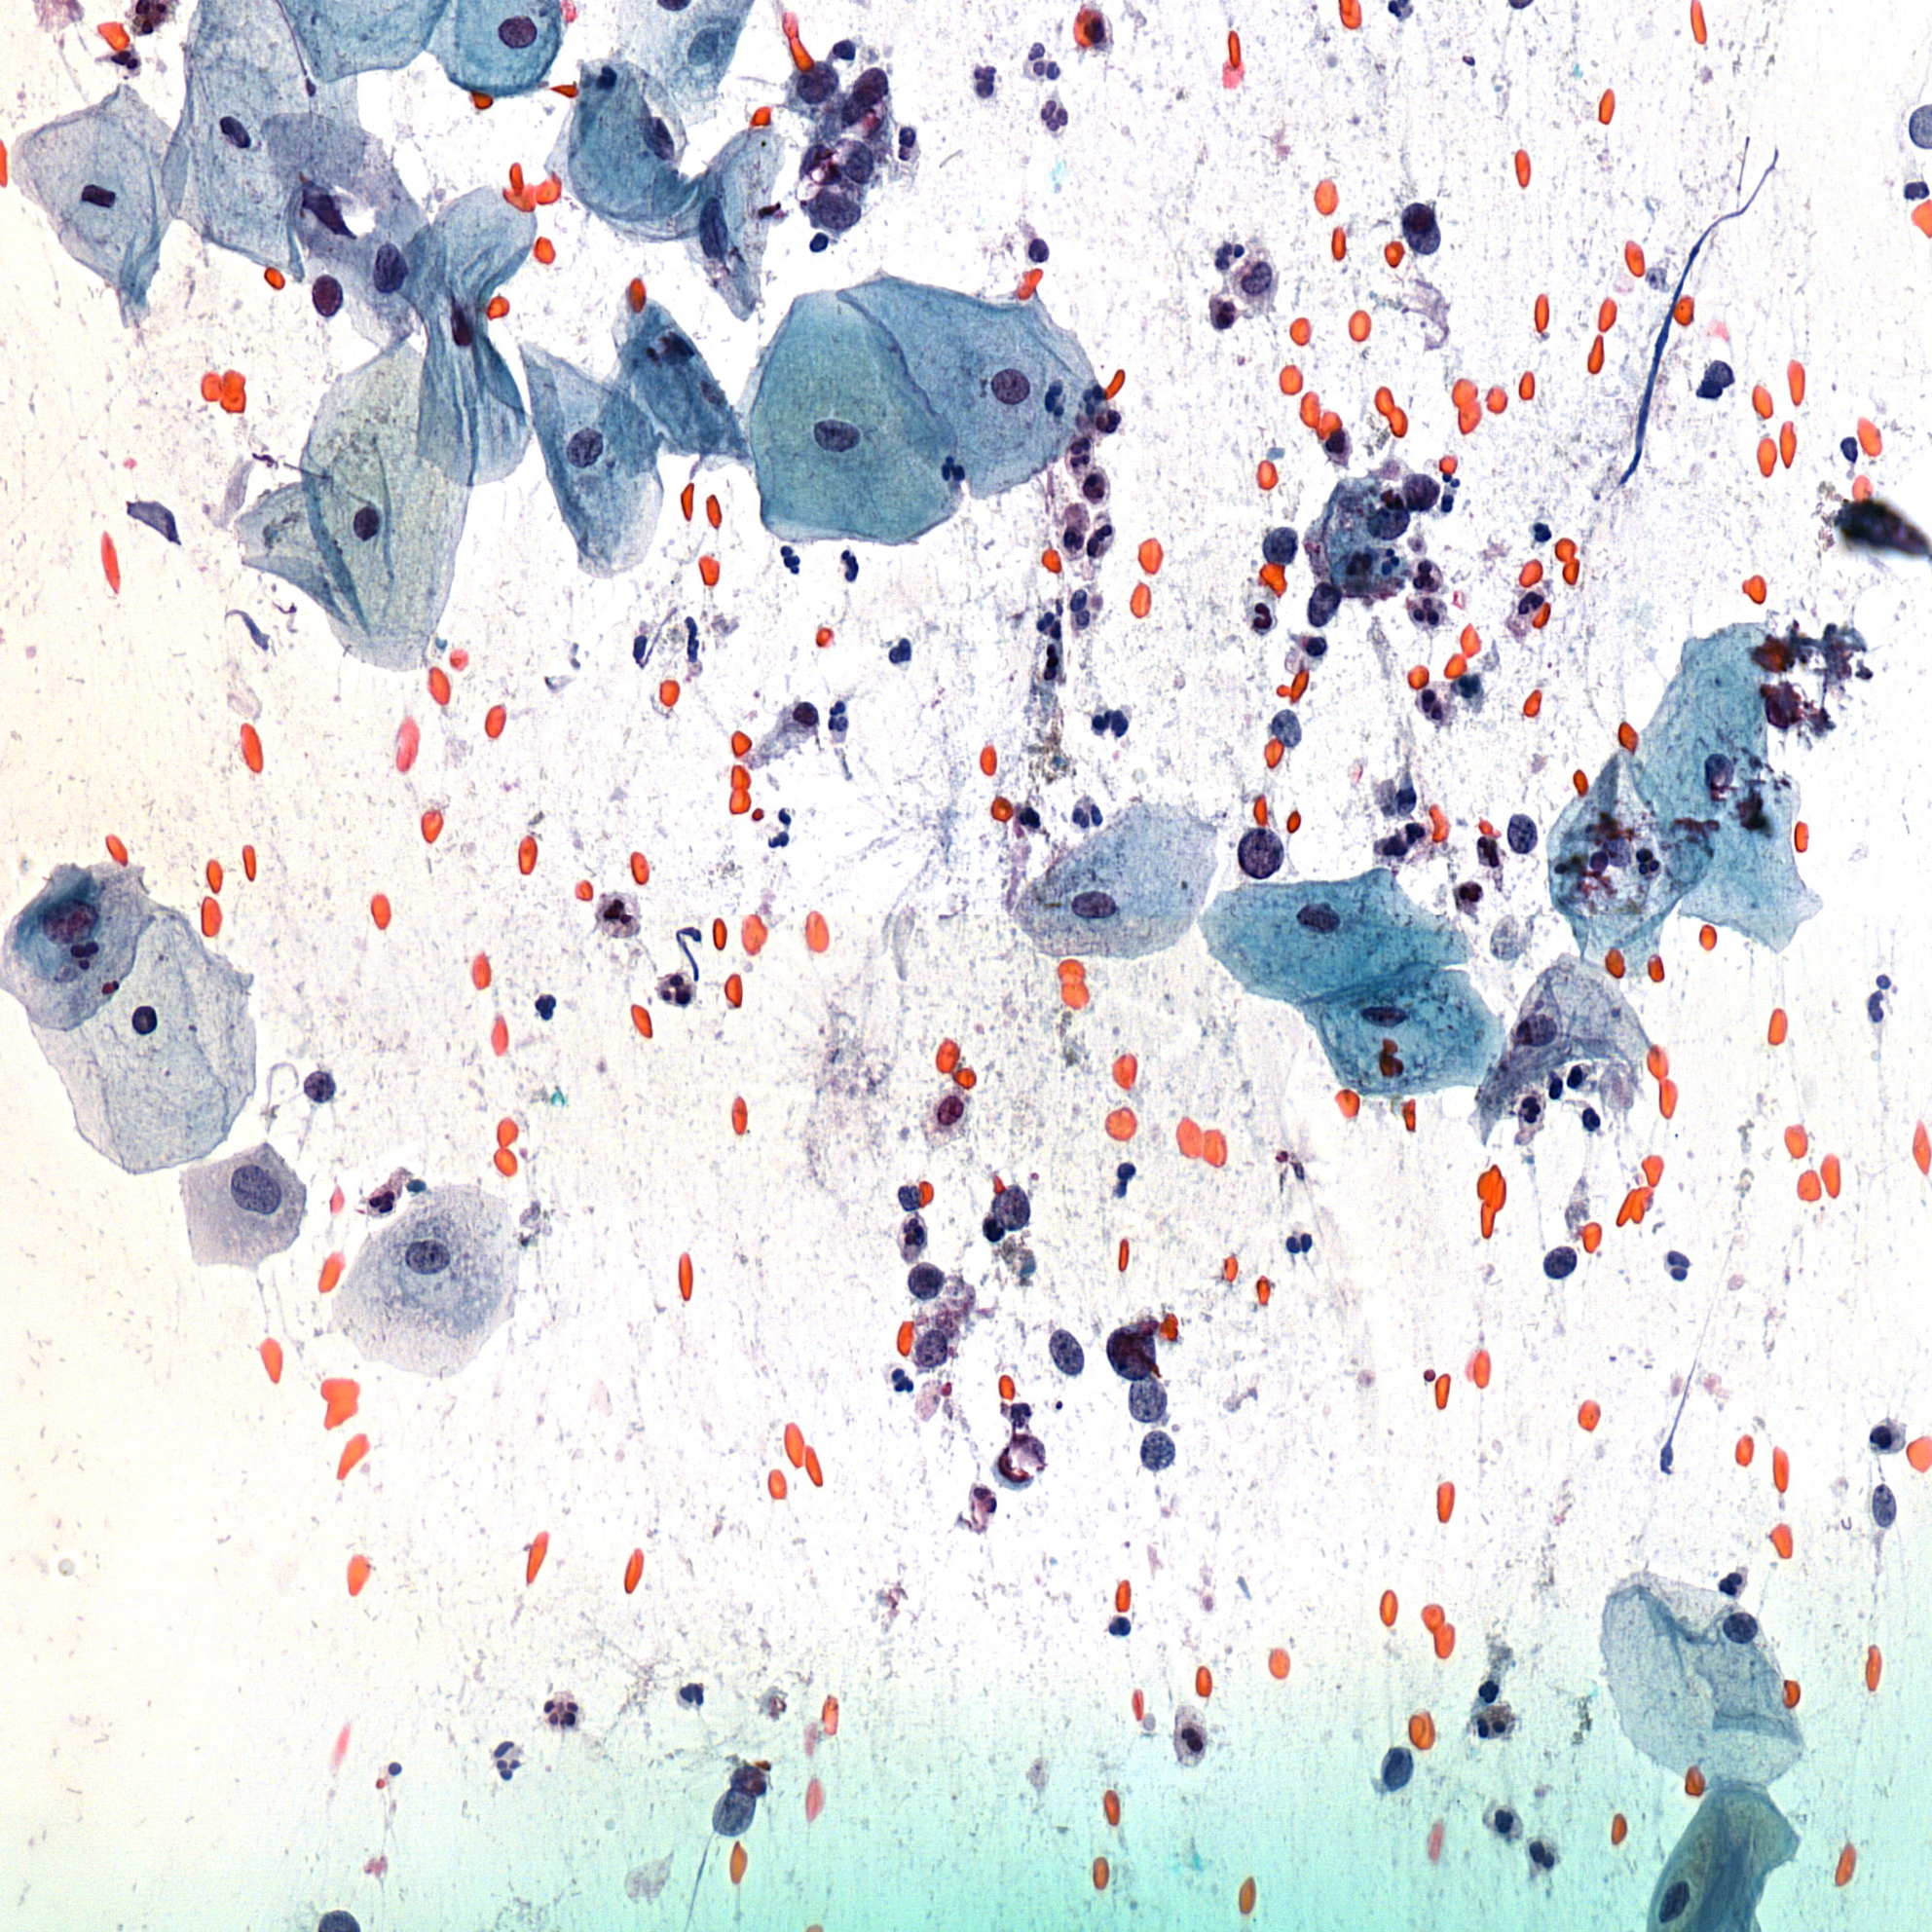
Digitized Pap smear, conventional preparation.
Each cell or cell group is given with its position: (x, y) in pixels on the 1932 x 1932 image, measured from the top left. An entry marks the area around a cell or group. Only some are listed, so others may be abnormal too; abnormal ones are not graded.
Negative for intraepithelial lesion or malignancy (NILM) at (425, 42)
Negative for intraepithelial lesion or malignancy (NILM) at (1109, 879)